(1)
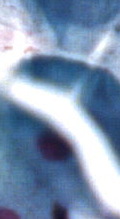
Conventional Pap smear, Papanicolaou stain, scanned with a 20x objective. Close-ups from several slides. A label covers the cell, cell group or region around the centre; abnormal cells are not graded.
Read as unsuitable for assessment.
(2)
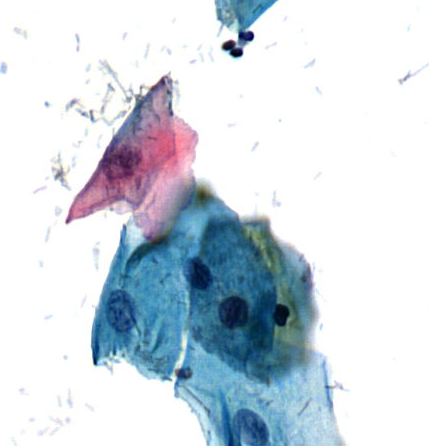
Interpretation: normal cells (NILM).
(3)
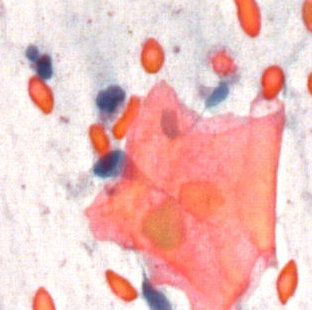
Classified as abnormal epithelial cells.